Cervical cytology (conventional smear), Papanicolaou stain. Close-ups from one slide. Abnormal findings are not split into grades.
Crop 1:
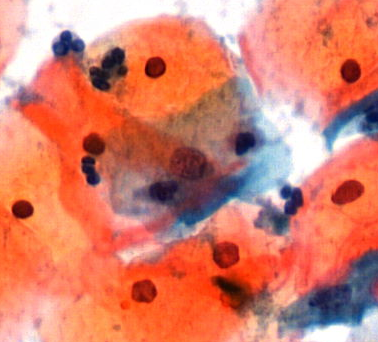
Negative for intraepithelial lesion or malignancy (NILM).
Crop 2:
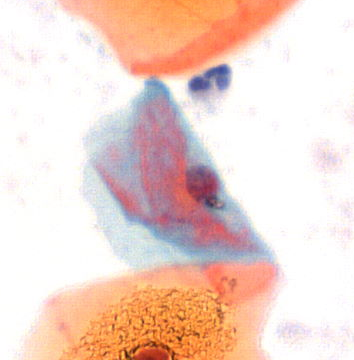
Negative for intraepithelial lesion or malignancy (NILM).
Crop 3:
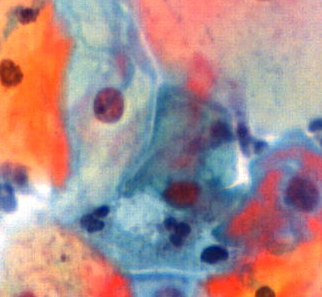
Negative for intraepithelial lesion or malignancy (NILM).